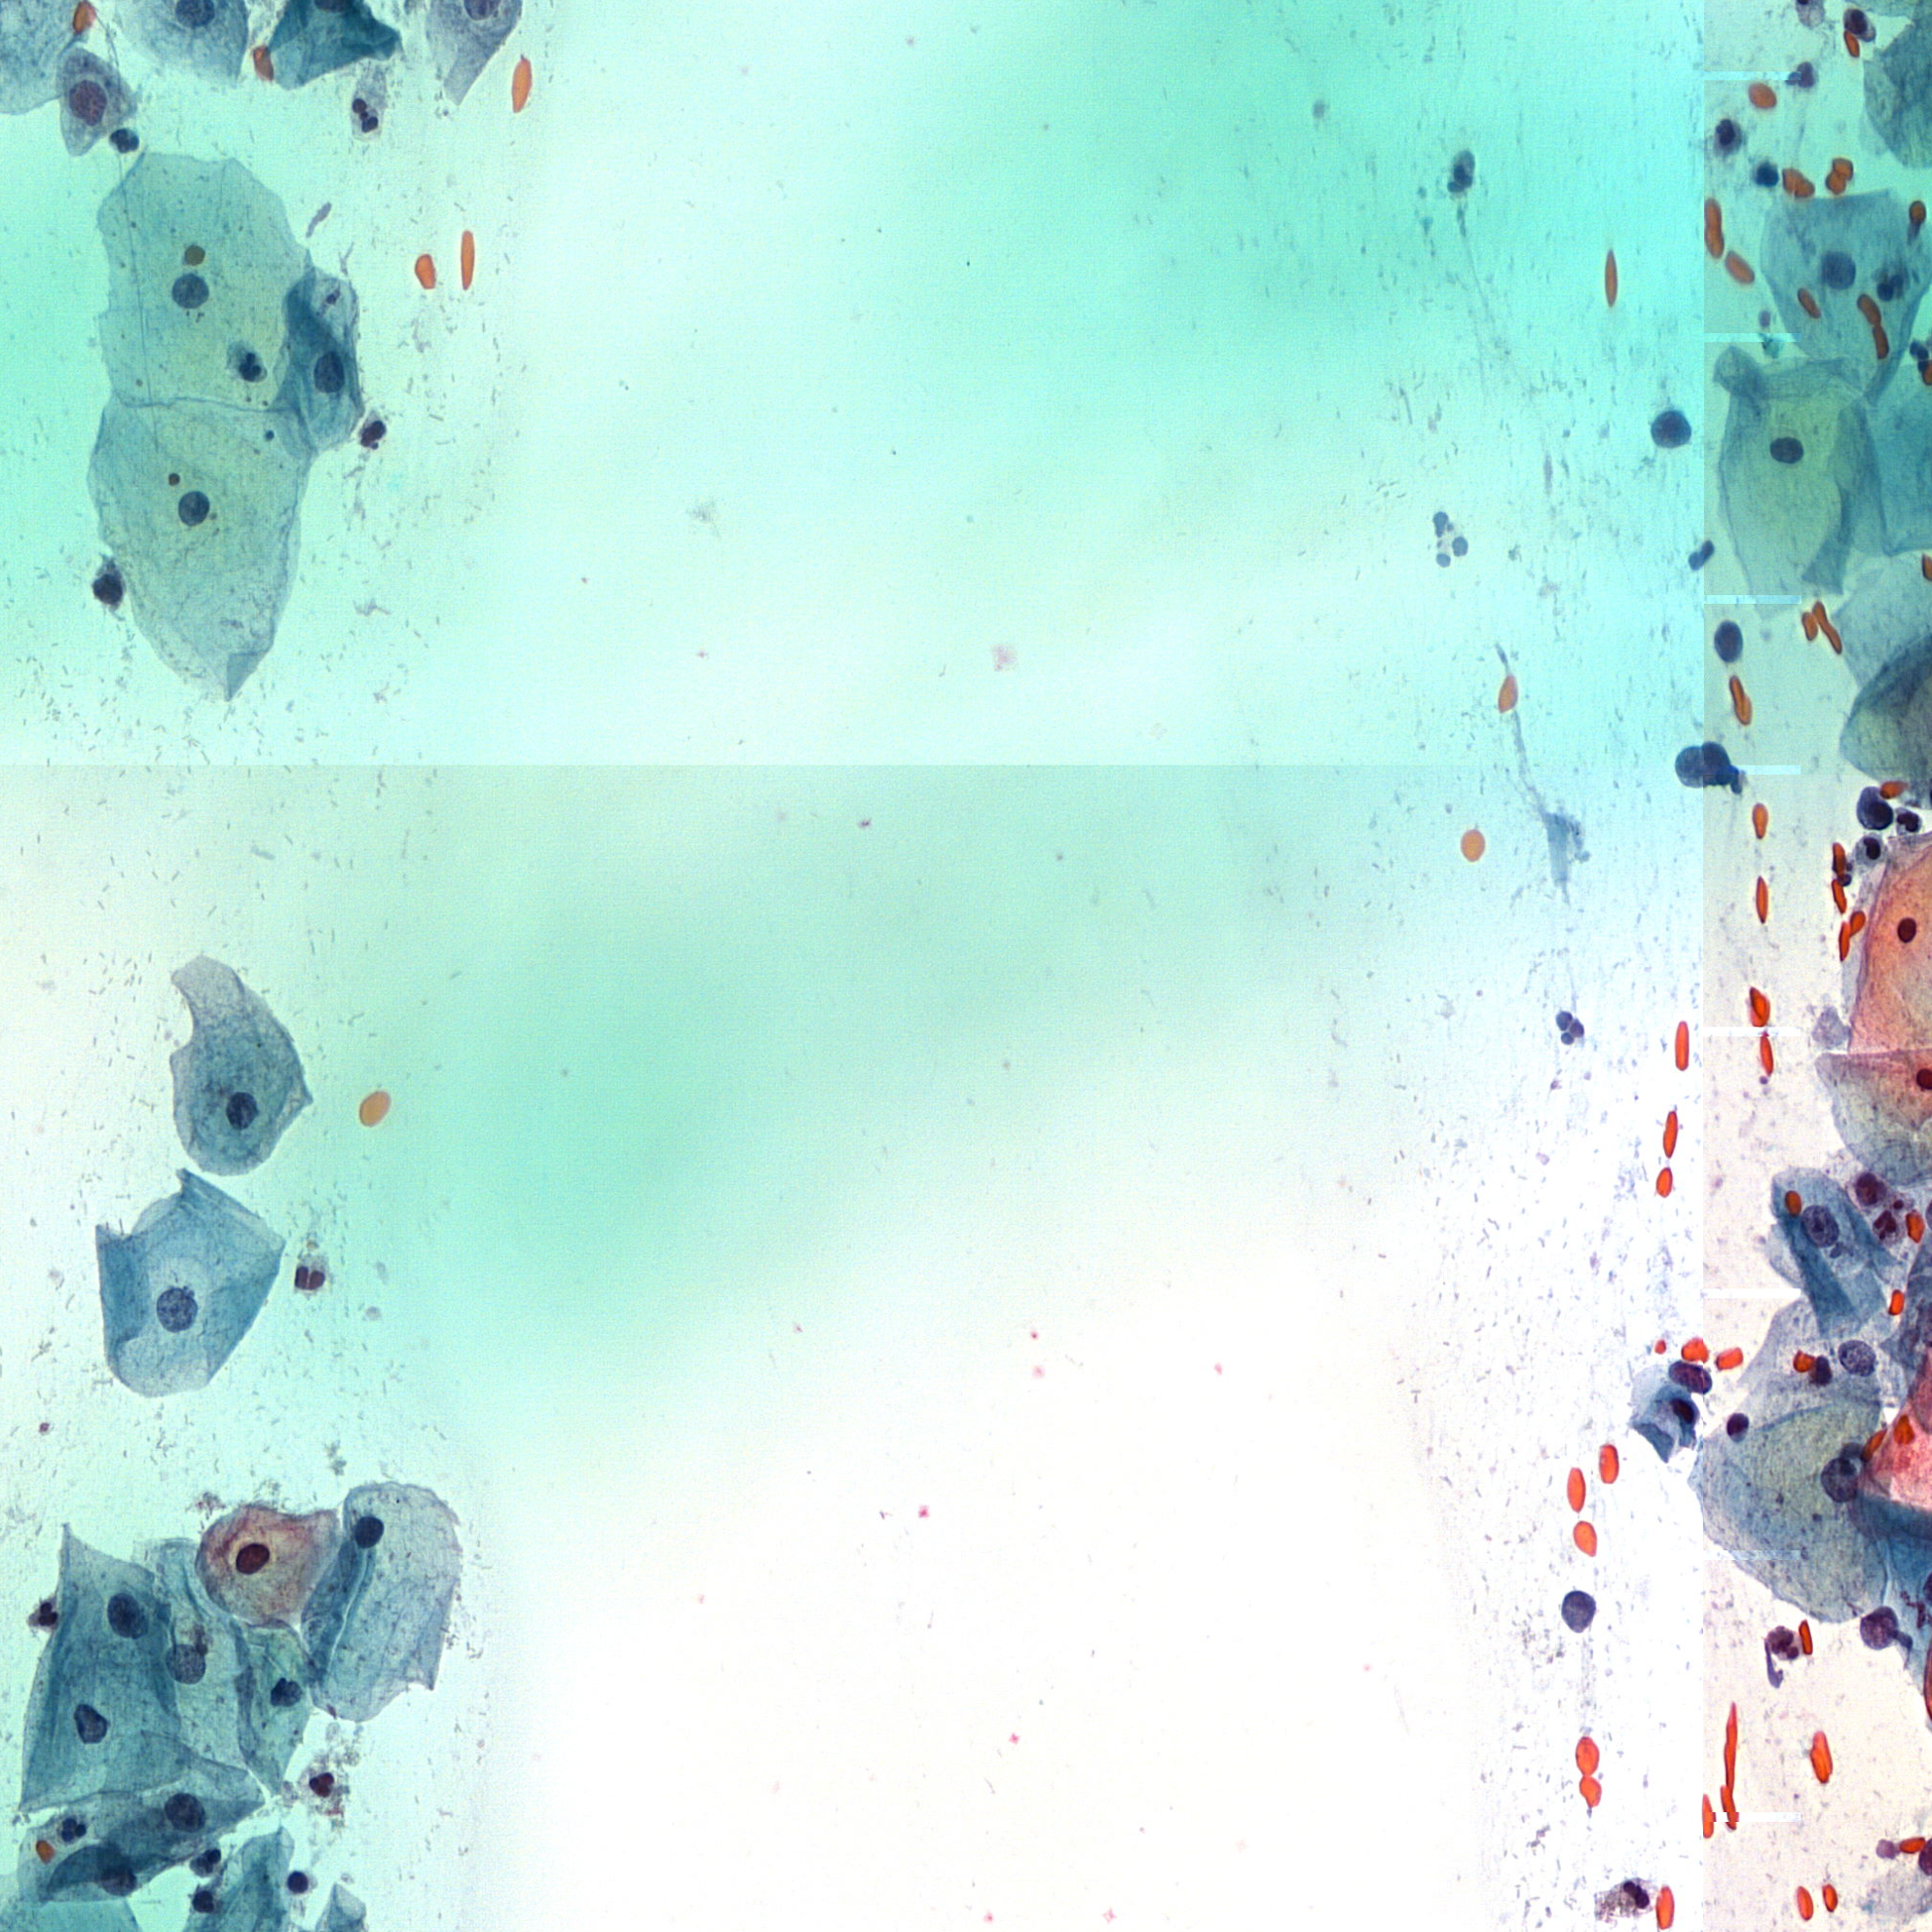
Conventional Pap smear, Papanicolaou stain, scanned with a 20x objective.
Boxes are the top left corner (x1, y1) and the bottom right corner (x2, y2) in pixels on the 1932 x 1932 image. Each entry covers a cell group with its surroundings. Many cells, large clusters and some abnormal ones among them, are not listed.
1. Abnormal cells (epithelial cell abnormality): x1=52, y1=0, x2=339, y2=162
2. Abnormal cells (epithelial cell abnormality): x1=0, y1=0, x2=199, y2=195
3. Normal cells (NILM): x1=1661, y1=93, x2=1932, y2=415
4. Normal cells (NILM): x1=184, y1=199, x2=449, y2=542
5. Normal cells (NILM): x1=1689, y1=1098, x2=1932, y2=1399